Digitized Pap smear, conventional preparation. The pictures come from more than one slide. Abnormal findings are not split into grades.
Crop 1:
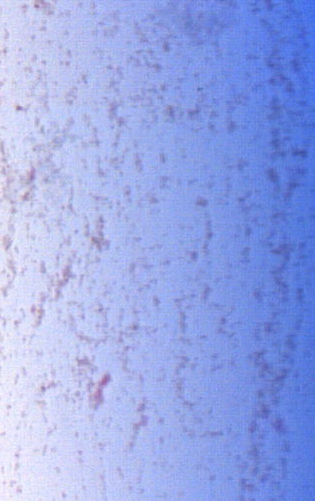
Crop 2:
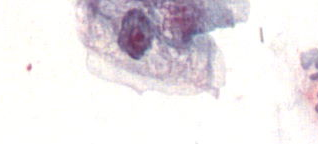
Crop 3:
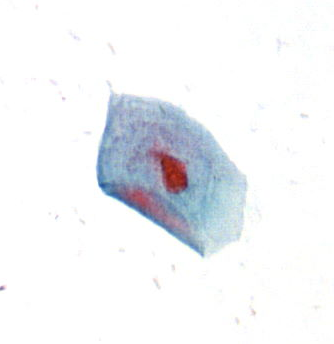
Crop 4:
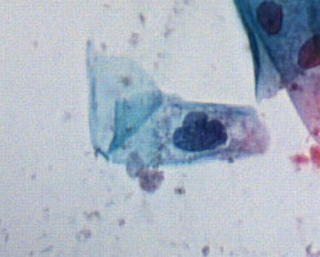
Crop 1: unsuitable for assessment
Crop 2: unsuitable for assessment
Crop 3: no epithelial abnormality (NILM)
Crop 4: epithelial cell abnormality